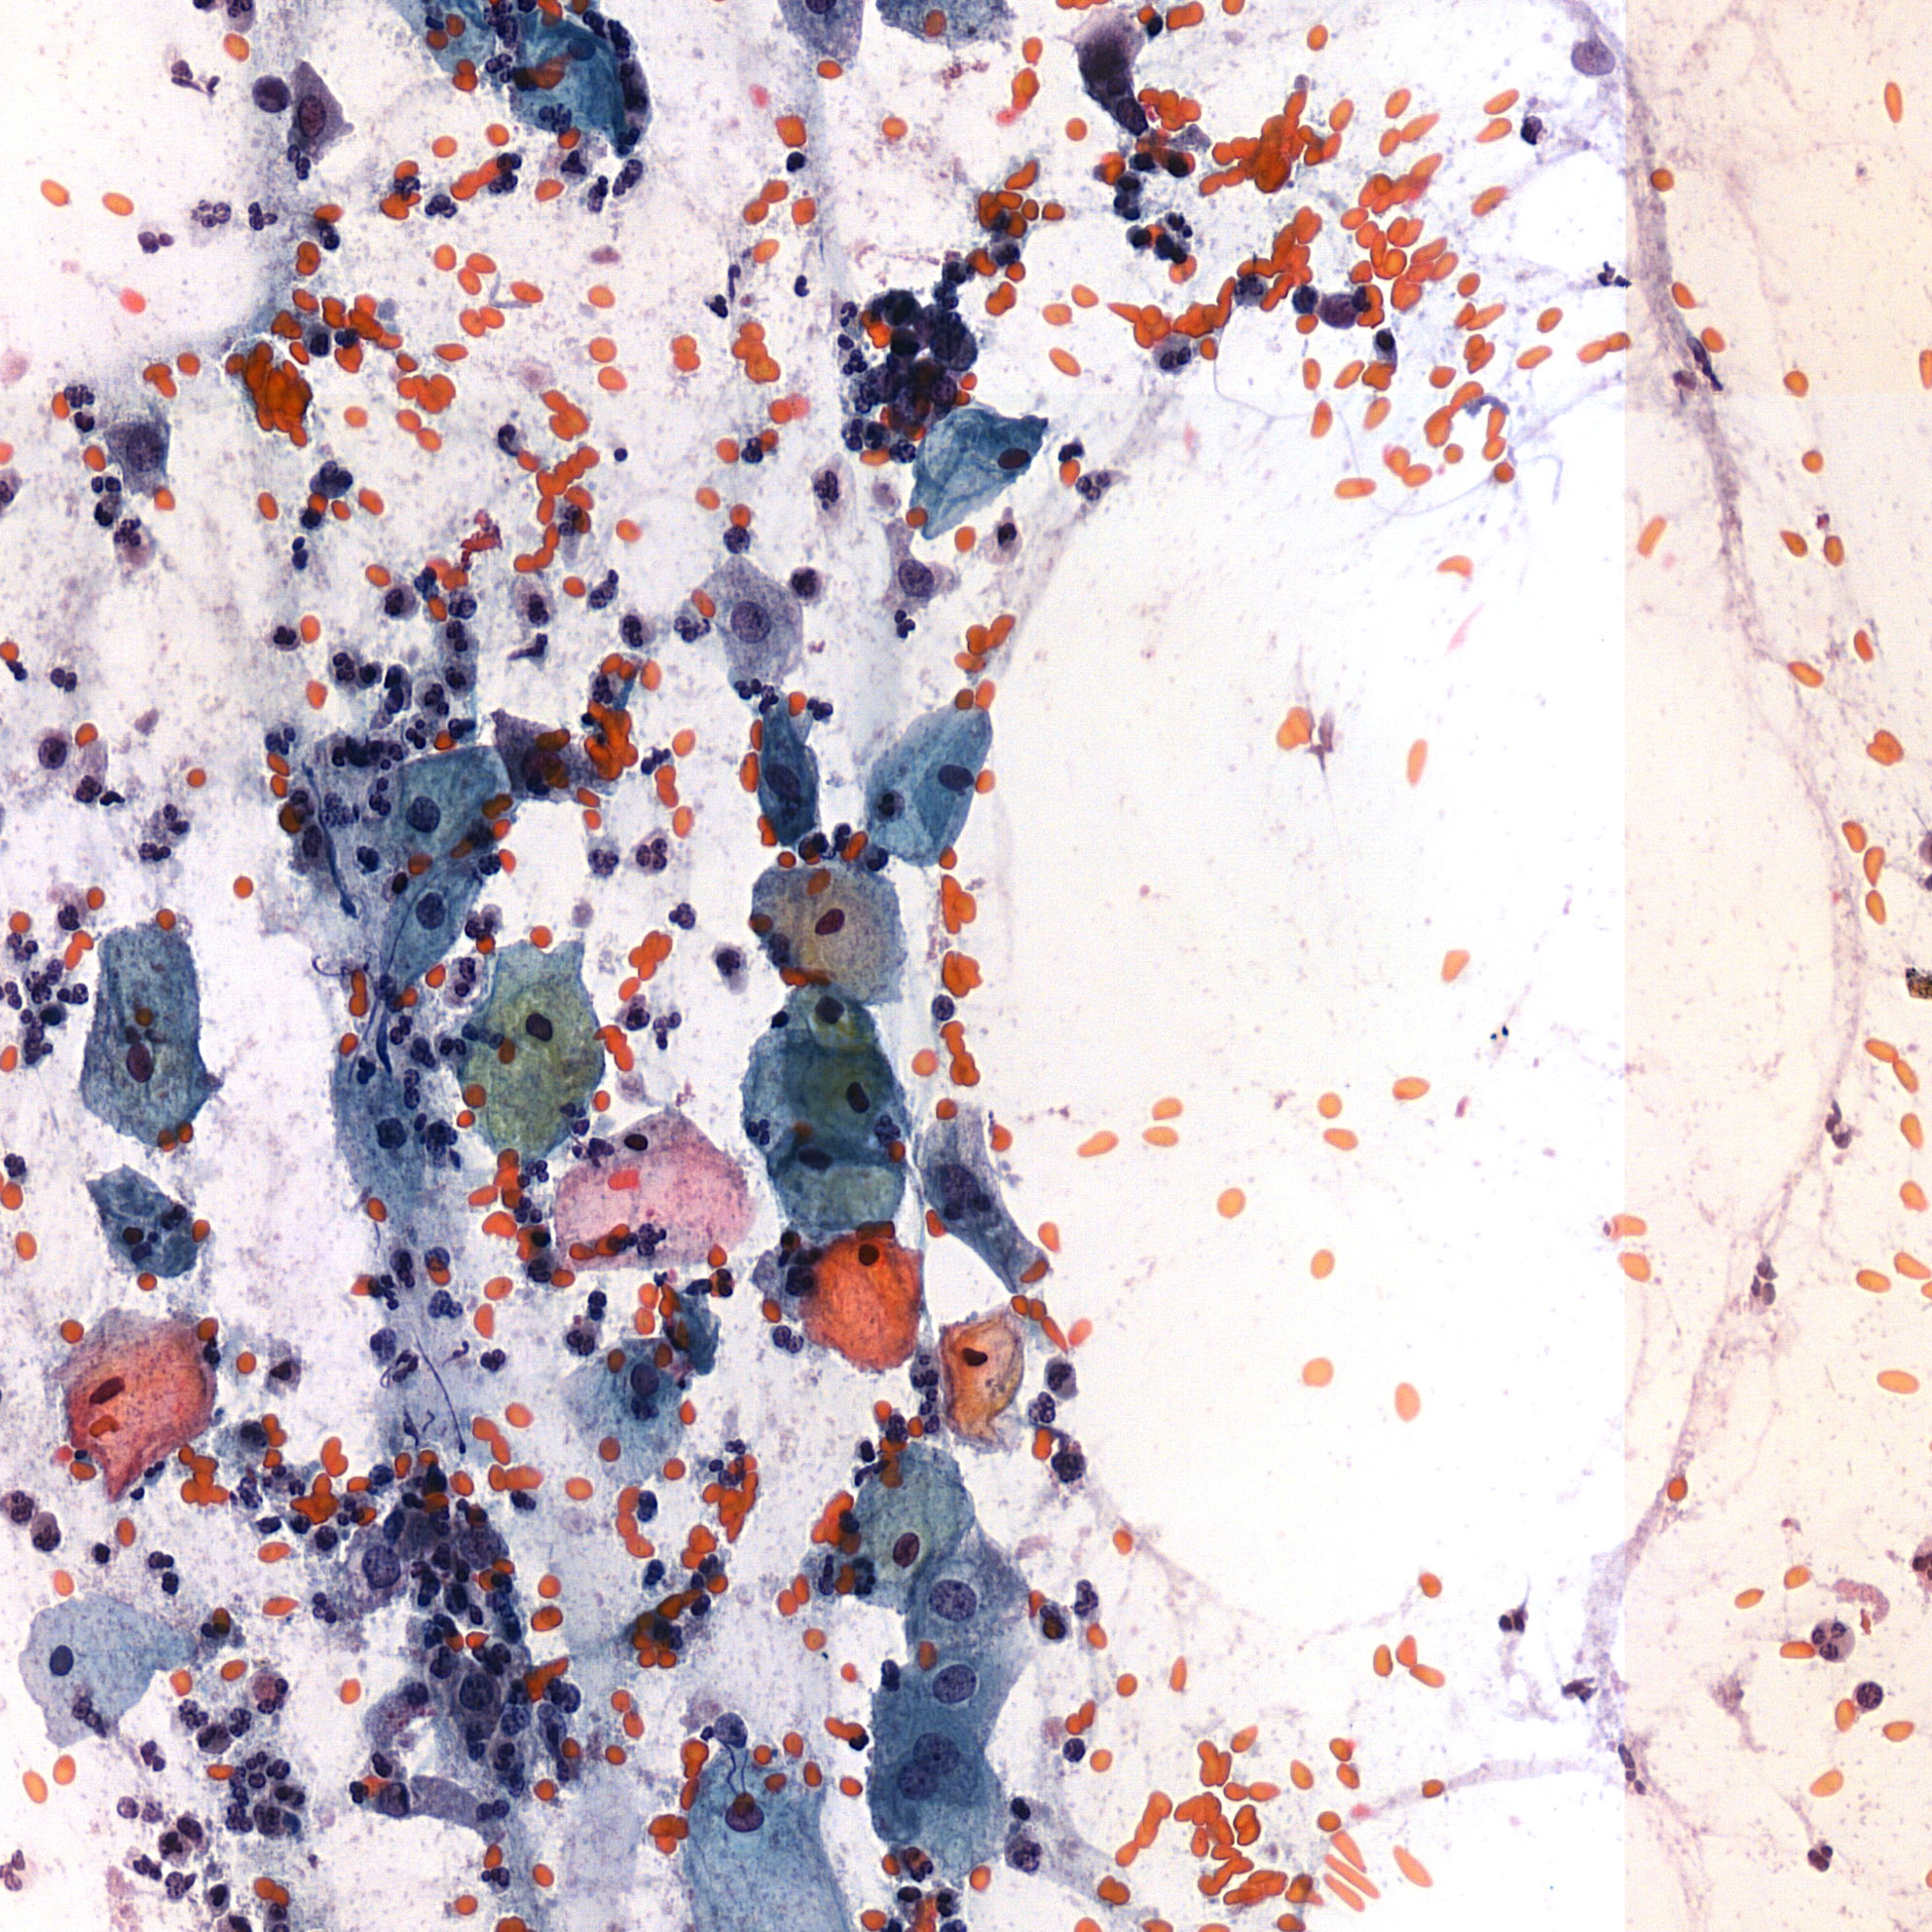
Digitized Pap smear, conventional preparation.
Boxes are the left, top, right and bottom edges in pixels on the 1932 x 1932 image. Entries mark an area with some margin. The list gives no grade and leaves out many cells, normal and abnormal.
- left=871, top=0, right=1086, bottom=114: not interpretable
- left=699, top=0, right=958, bottom=156: not interpretable
- left=1566, top=54, right=1786, bottom=259: not interpretable
- left=766, top=630, right=1067, bottom=952: normal cells (NILM)
- left=204, top=642, right=624, bottom=1069: normal cells (NILM)
- left=245, top=943, right=534, bottom=1297: normal cells (NILM)
- left=486, top=1260, right=773, bottom=1558: normal cells (NILM)
- left=595, top=1656, right=937, bottom=1932: normal cells (NILM)